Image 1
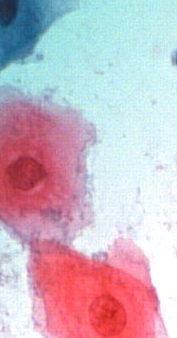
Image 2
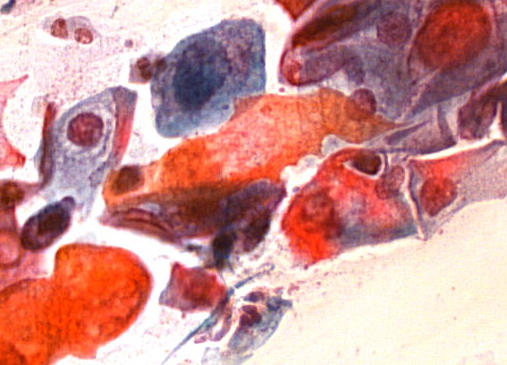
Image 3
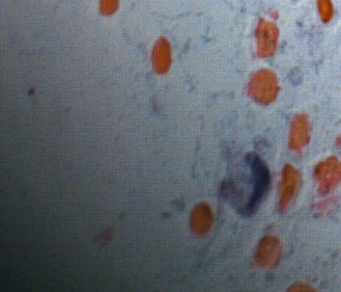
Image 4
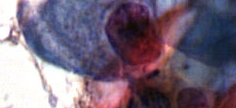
Digitized Pap smear, conventional preparation.
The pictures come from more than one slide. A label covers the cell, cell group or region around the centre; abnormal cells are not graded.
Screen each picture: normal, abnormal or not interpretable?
Image 1: not interpretable
Image 2: abnormal epithelial cells
Image 3: not interpretable
Image 4: not interpretable